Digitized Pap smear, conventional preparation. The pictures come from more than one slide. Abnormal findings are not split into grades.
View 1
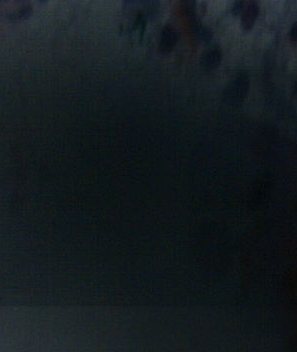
Classified as not interpretable.
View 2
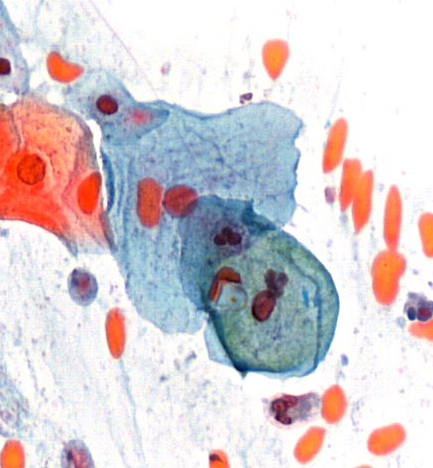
Interpretation: no epithelial abnormality (NILM).
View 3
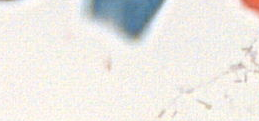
Seen here: not interpretable.